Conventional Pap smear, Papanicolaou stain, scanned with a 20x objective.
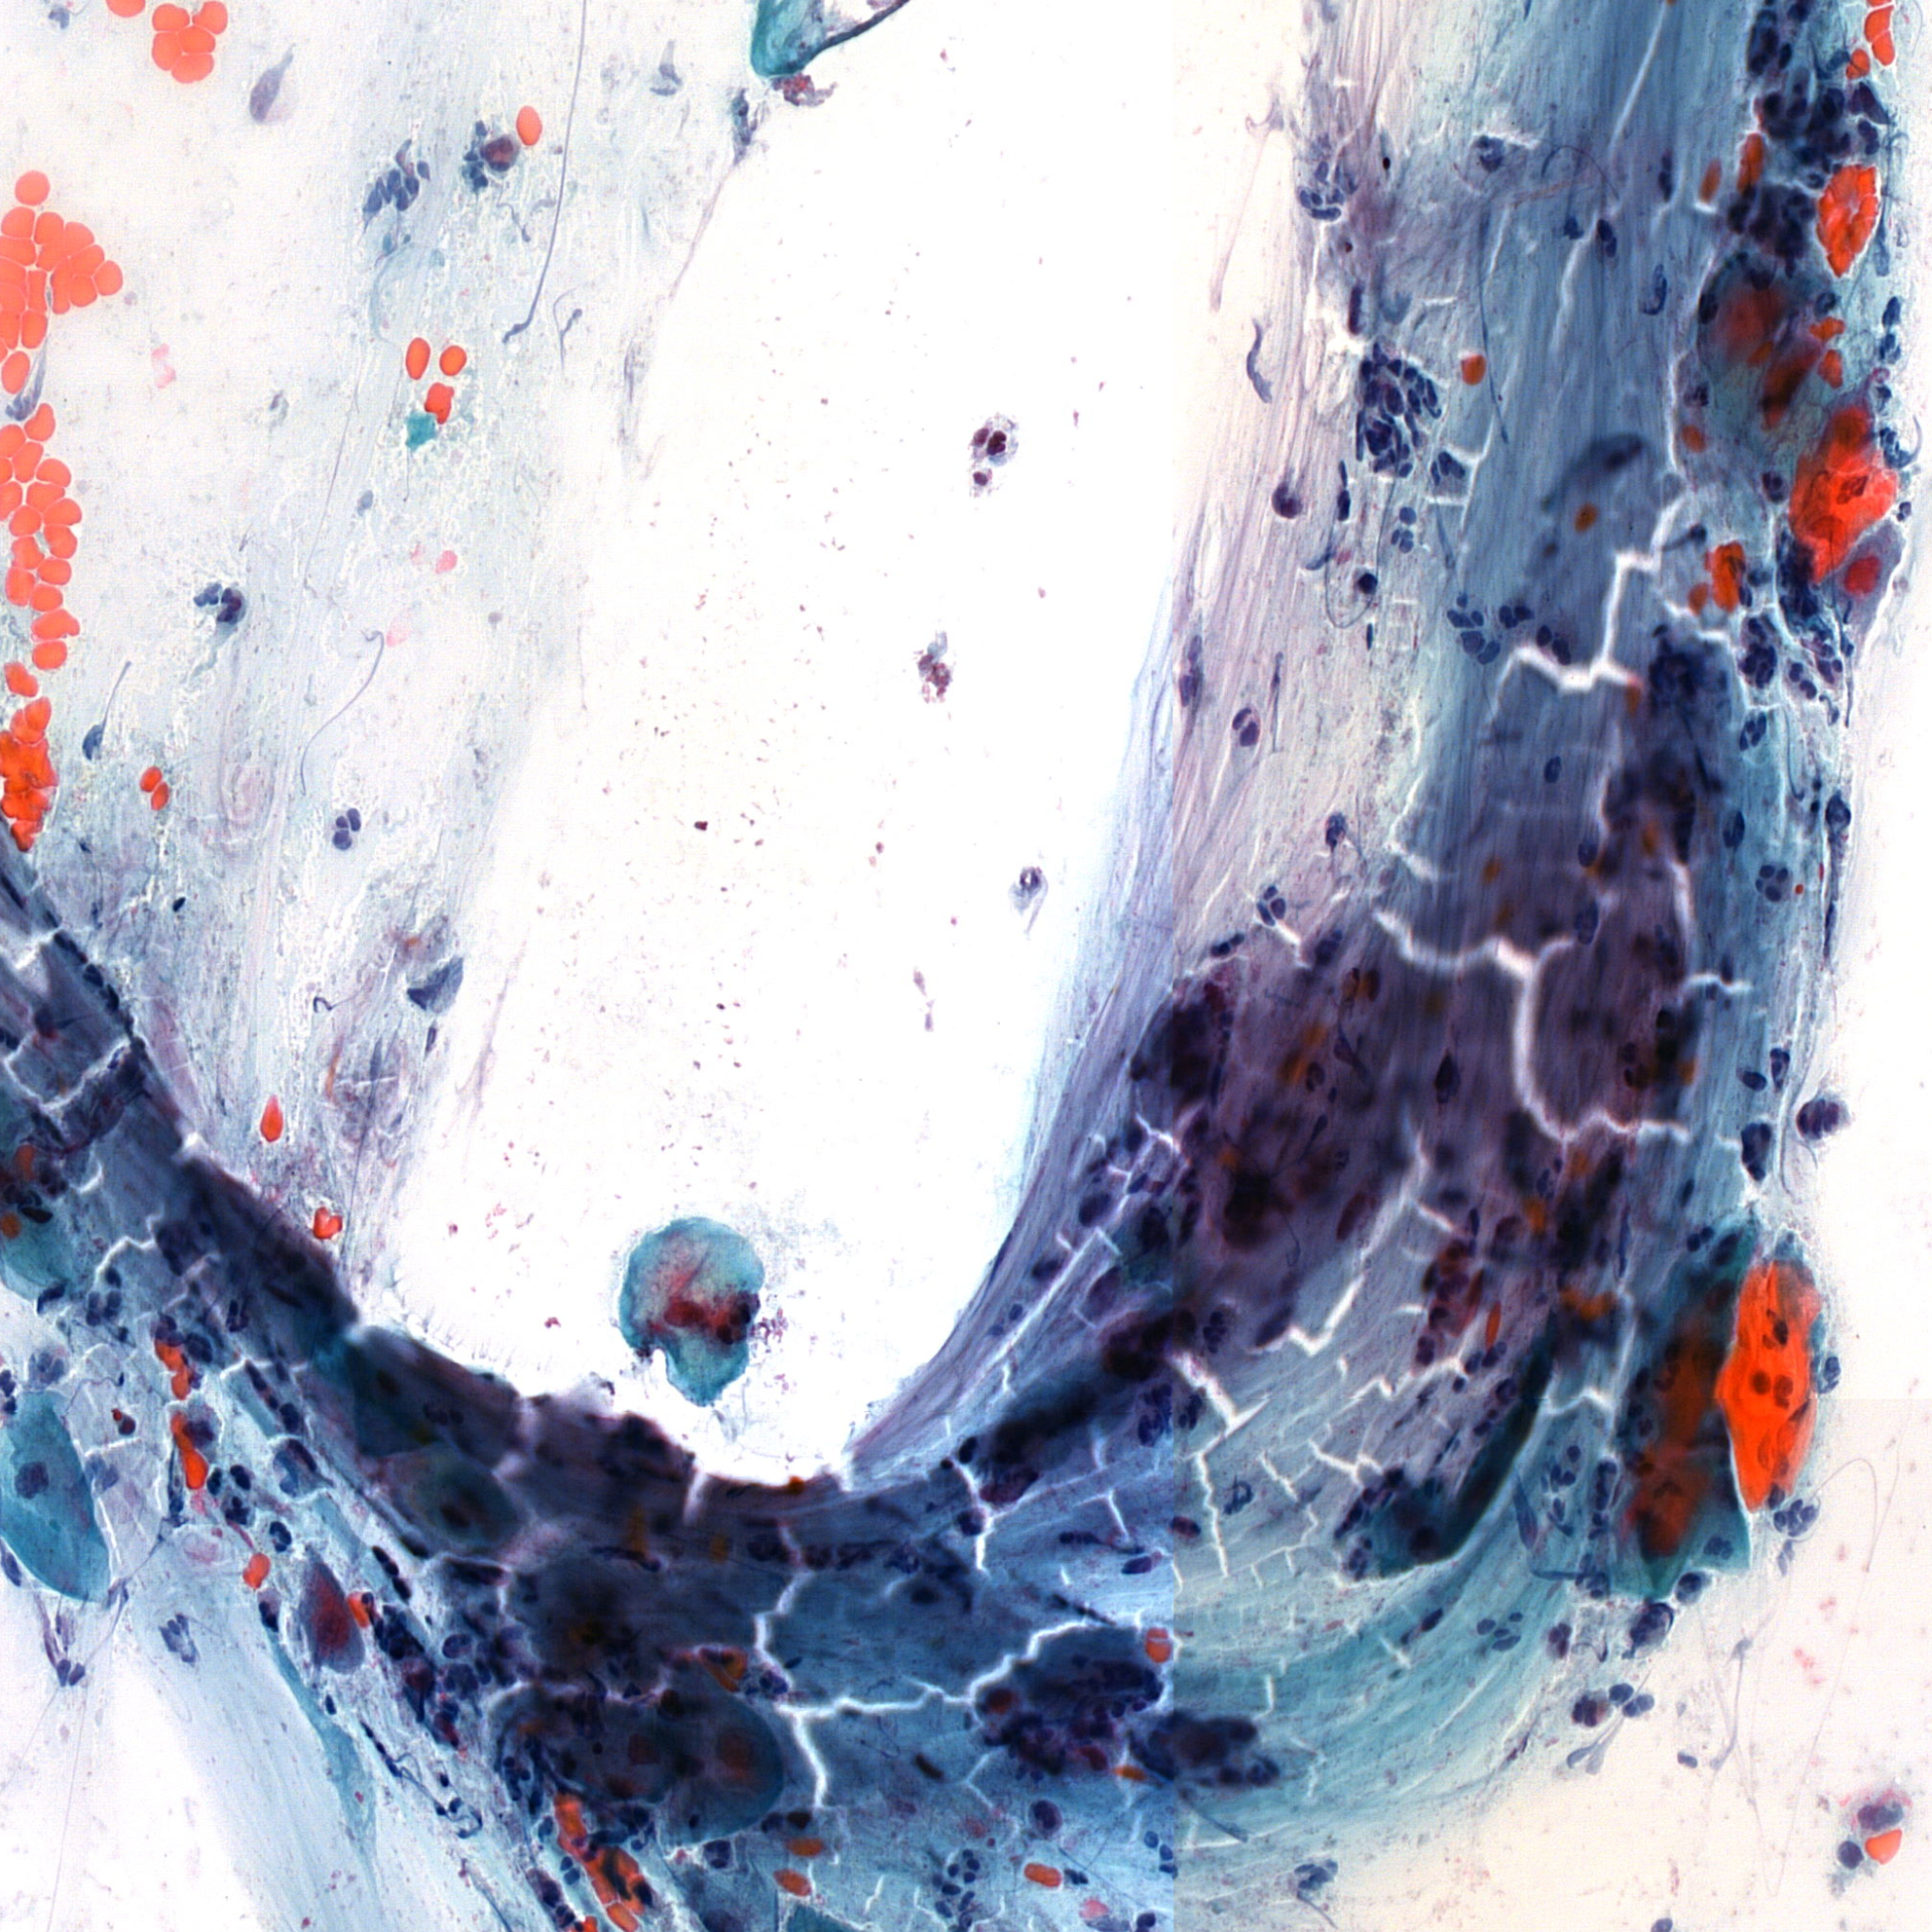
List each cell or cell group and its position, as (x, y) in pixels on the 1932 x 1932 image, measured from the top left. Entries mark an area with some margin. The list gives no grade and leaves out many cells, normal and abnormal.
Normal, NILM: (685, 1313); (1747, 1385); (51, 1488)
Not interpretable: (1592, 1018); (1018, 1878)